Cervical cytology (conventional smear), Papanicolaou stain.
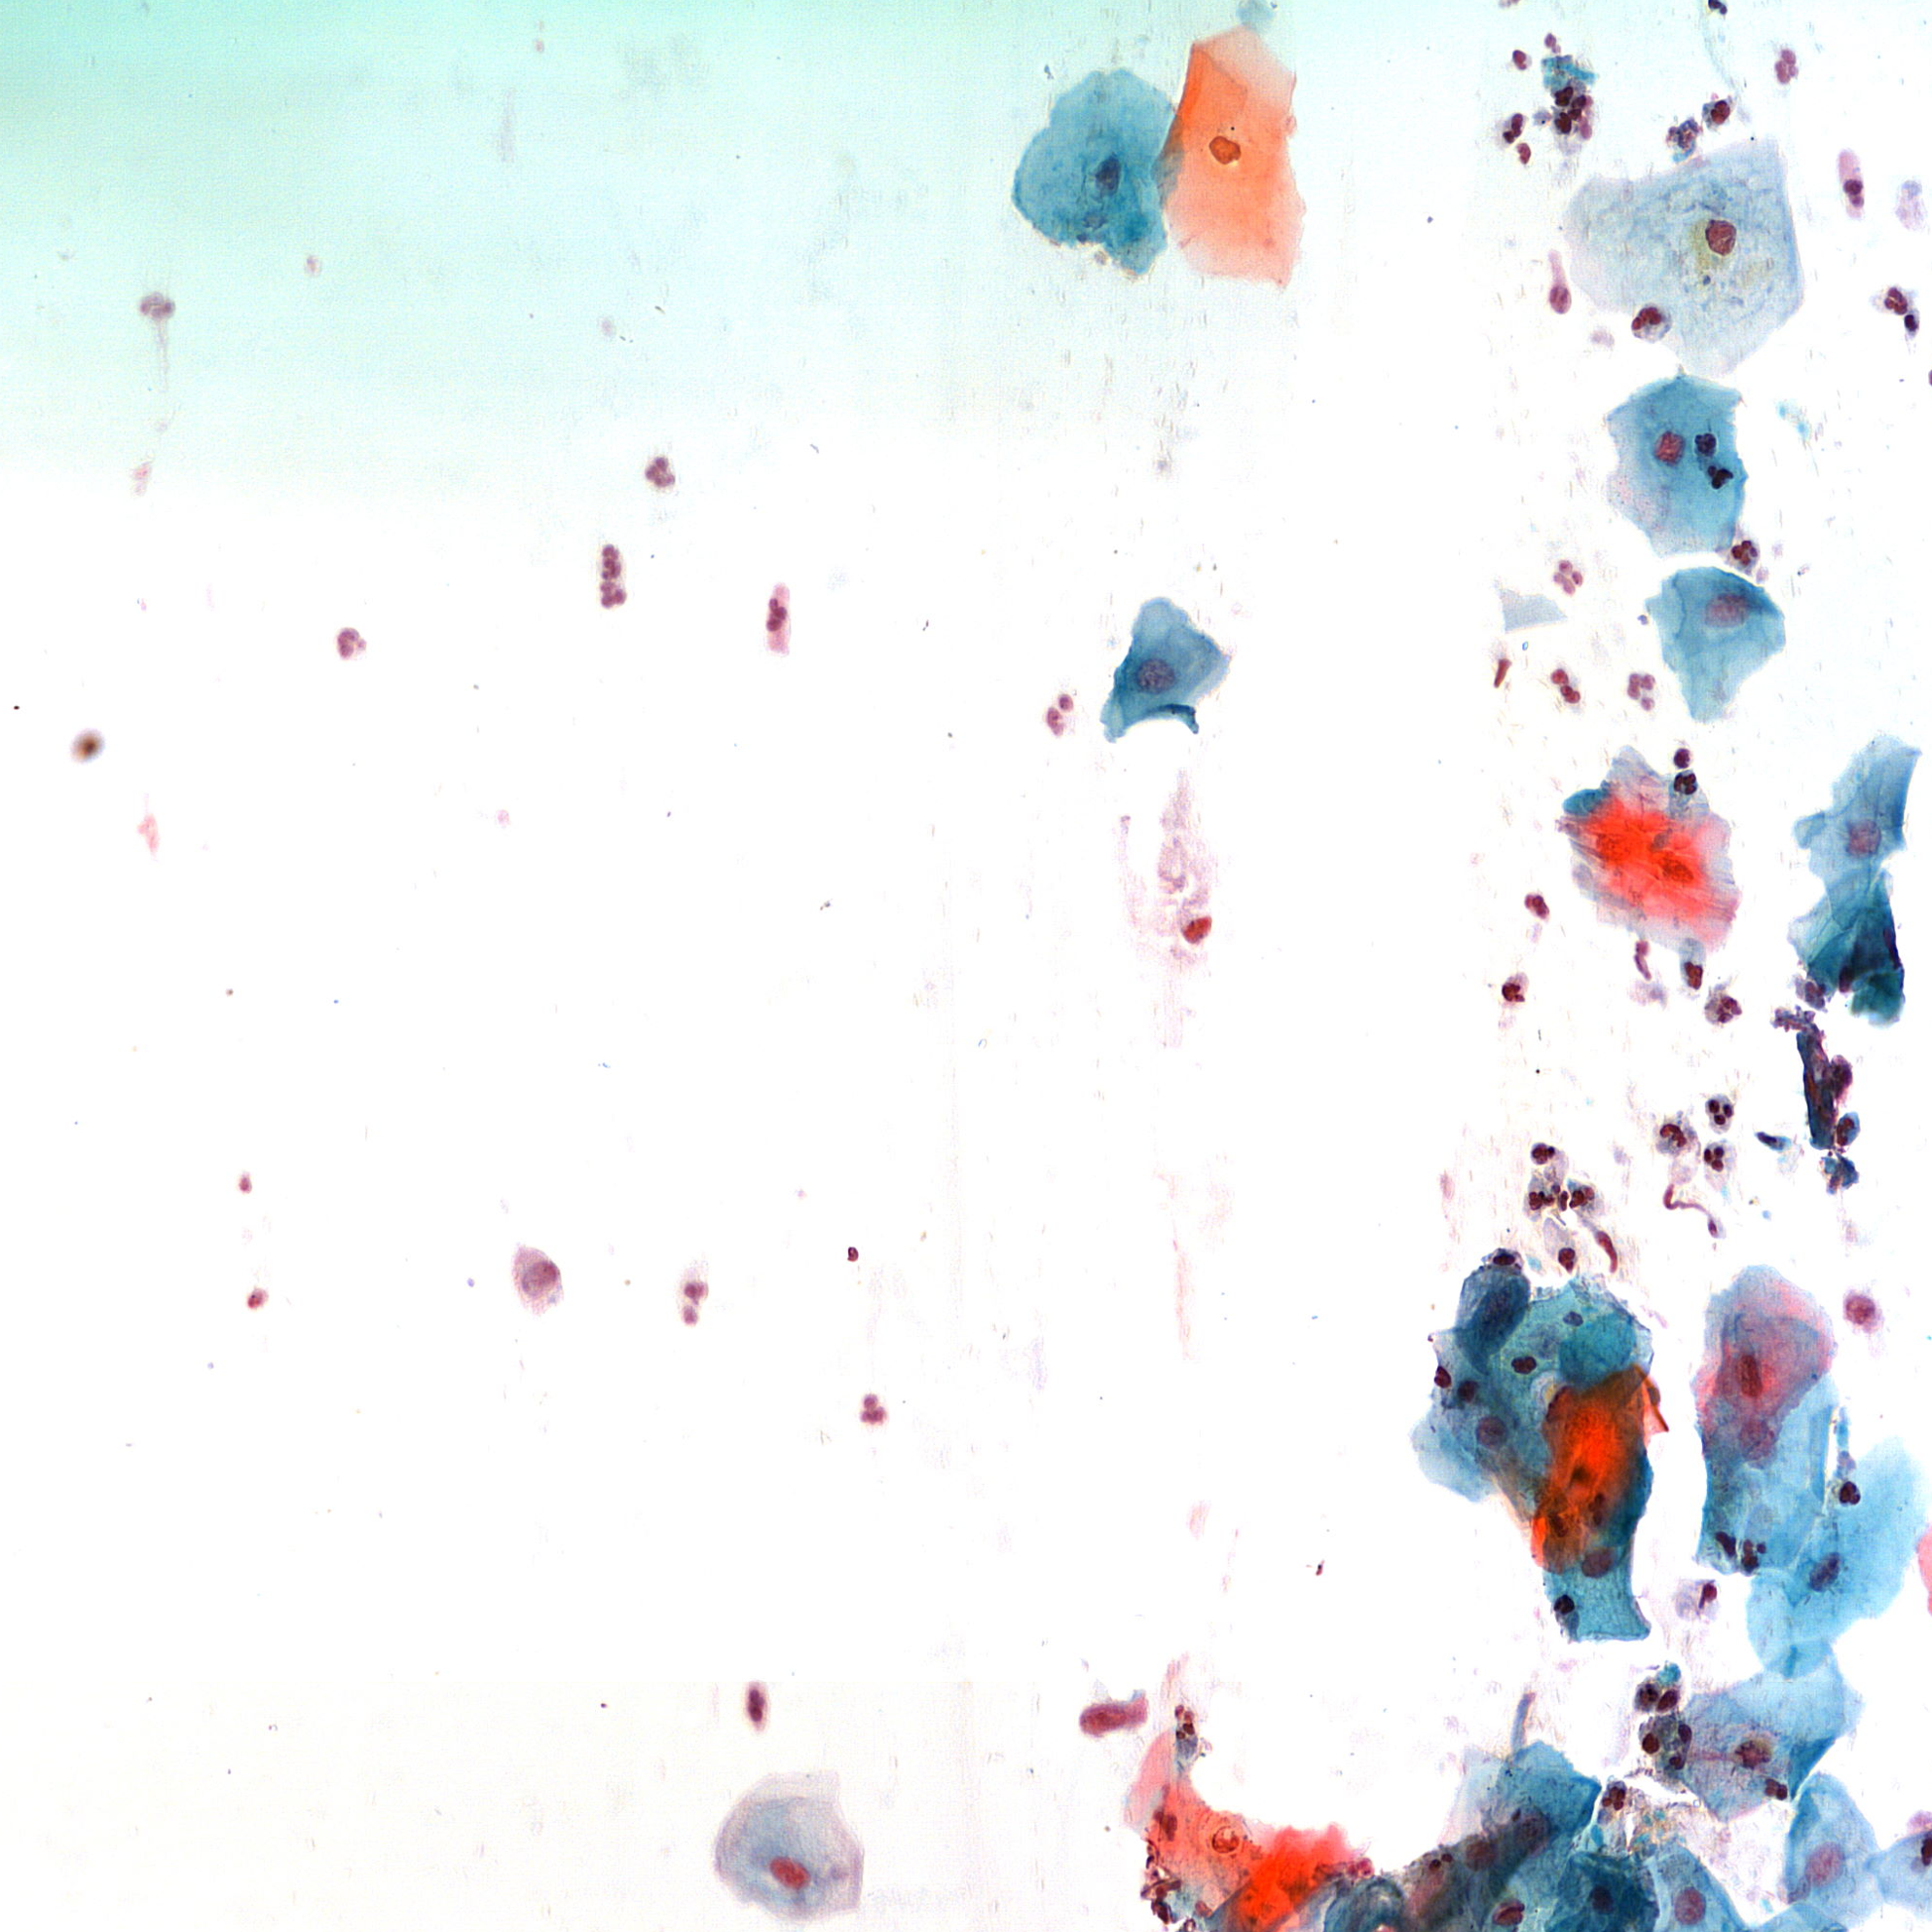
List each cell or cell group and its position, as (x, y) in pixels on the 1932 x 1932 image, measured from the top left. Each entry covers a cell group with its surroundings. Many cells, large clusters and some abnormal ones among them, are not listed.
Negative for intraepithelial lesion or malignancy (NILM): (1702, 241); (1543, 1453)